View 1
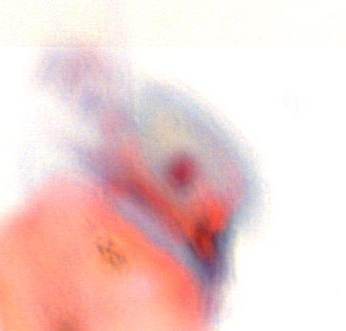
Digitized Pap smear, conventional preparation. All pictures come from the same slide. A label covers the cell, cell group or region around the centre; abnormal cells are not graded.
Seen here: not interpretable.
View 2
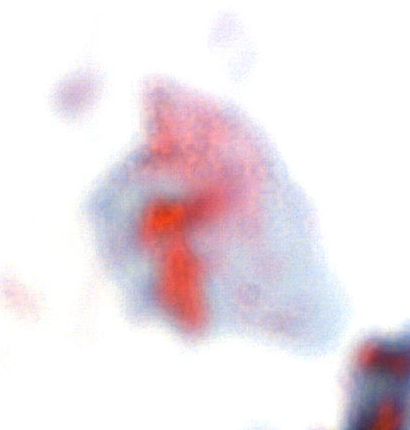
Read as not interpretable.
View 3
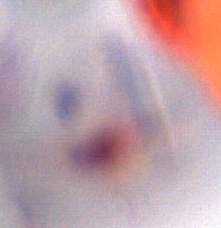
Seen here: not interpretable.